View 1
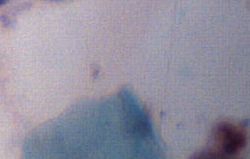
Conventional Pap smear, Papanicolaou stain, scanned with a 20x objective.
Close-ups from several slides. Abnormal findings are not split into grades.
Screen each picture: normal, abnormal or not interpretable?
Interpretation: not suitable for evaluation.
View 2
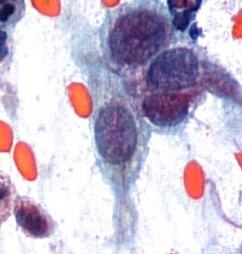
Seen here: abnormal epithelial cells.
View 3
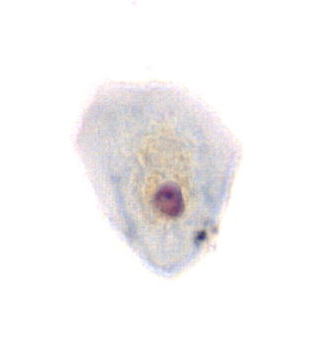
Classified as not suitable for evaluation.
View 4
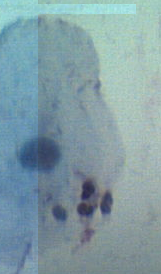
Read as no epithelial abnormality (NILM).
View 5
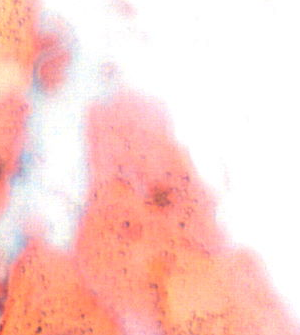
Not suitable for evaluation.